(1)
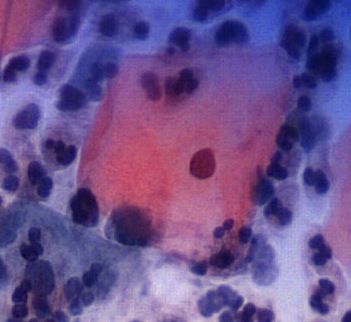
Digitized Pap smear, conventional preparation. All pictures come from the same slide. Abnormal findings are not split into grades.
{"screening_result": "normal cells (NILM)"}
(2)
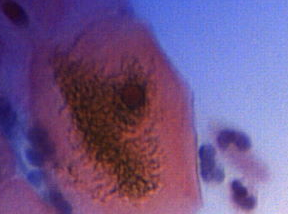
{"screening_result": "normal cells (NILM)"}
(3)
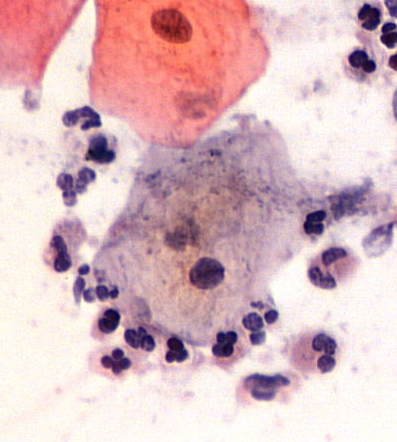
{"screening_result": "normal cells (NILM)"}
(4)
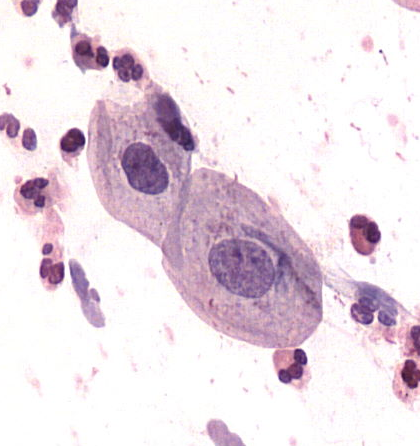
{"screening_result": "abnormal cells (epithelial cell abnormality)"}
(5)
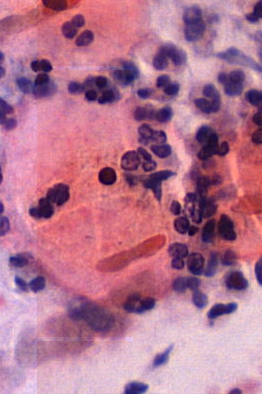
{"screening_result": "normal cells (NILM)"}
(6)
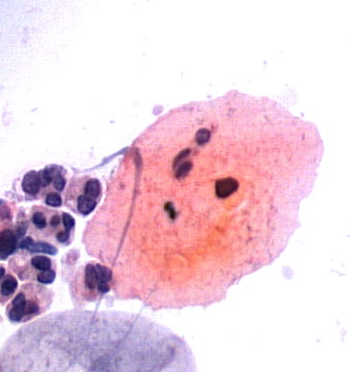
{"screening_result": "normal cells (NILM)"}
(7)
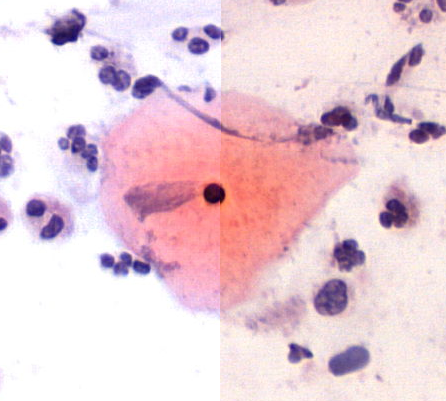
{"screening_result": "normal cells (NILM)"}
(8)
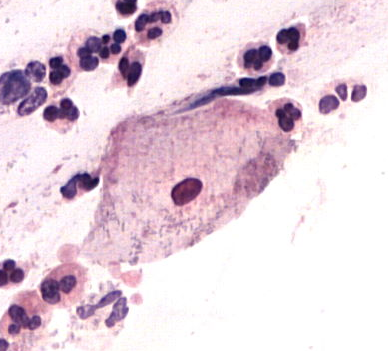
{"screening_result": "normal cells (NILM)"}